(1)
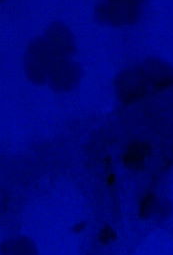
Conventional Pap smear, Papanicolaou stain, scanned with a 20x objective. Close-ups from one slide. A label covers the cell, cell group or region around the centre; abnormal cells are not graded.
Screening result: not suitable for evaluation
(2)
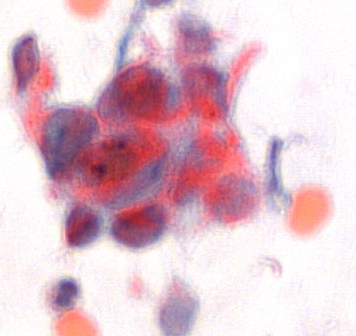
Screening result: abnormal cells (epithelial cell abnormality)
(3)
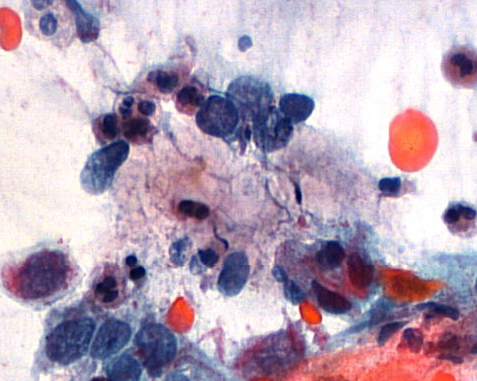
Screening result: abnormal cells (epithelial cell abnormality)